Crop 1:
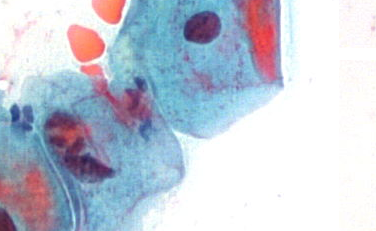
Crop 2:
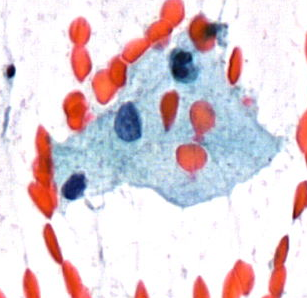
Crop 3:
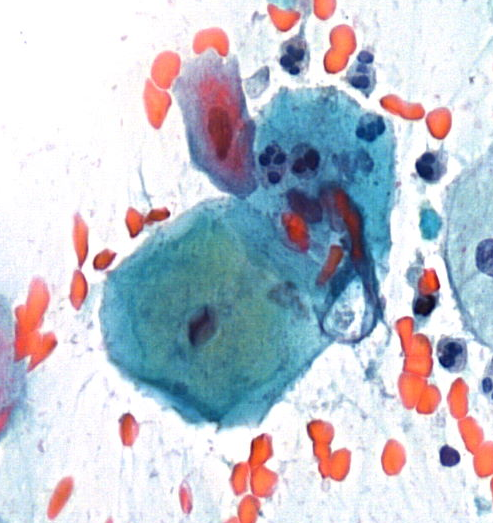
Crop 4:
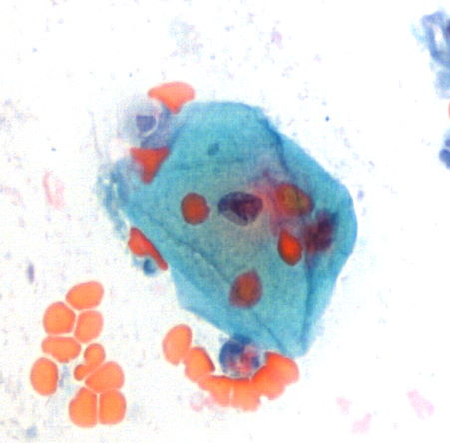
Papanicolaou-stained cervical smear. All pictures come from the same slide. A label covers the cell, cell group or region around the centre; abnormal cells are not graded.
{"crop_1": "normal cells (NILM)", "crop_2": "normal cells (NILM)", "crop_3": "normal cells (NILM)", "crop_4": "normal cells (NILM)"}